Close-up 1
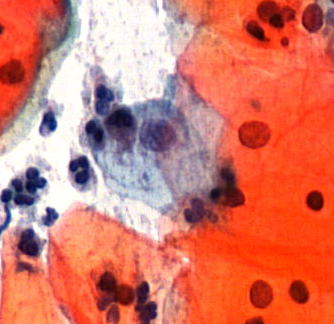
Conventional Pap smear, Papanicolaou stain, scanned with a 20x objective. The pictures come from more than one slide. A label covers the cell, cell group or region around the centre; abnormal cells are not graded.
Classified as normal cells (NILM).
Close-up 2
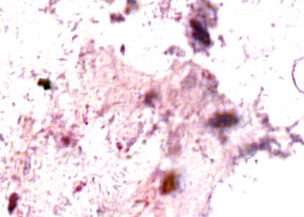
Classified as unsuitable for assessment.
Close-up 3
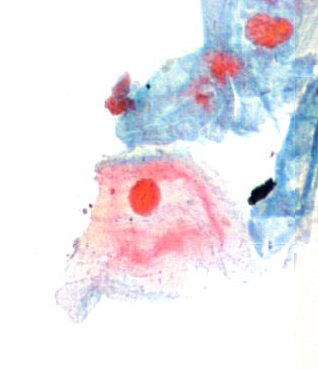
Classified as normal cells (NILM).
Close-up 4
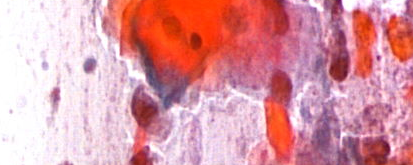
Interpretation: unsuitable for assessment.
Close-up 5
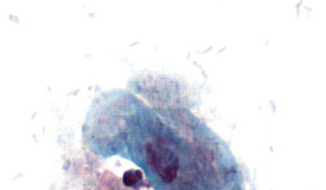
Read as unsuitable for assessment.